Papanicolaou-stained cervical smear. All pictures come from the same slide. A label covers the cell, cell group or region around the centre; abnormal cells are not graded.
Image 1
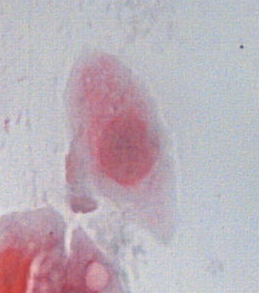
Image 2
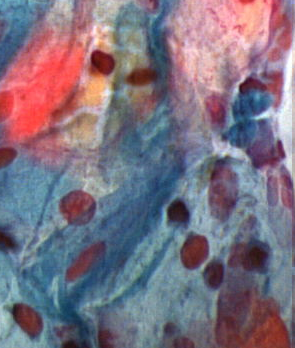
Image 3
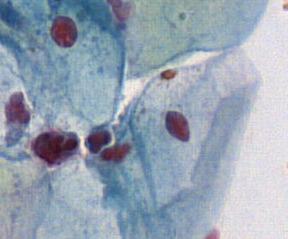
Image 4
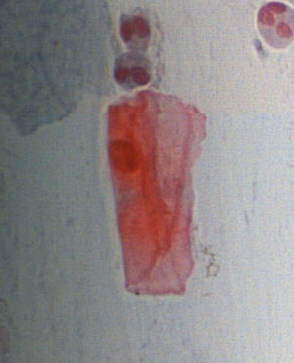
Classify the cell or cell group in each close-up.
Image 1: epithelial cell abnormality
Image 2: no epithelial abnormality (NILM)
Image 3: no epithelial abnormality (NILM)
Image 4: no epithelial abnormality (NILM)